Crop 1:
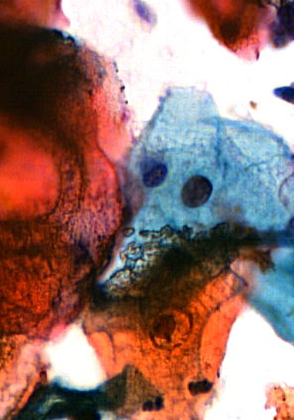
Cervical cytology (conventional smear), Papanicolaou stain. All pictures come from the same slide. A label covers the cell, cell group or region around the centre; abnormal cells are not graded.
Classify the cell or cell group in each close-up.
Read as normal cells (NILM).
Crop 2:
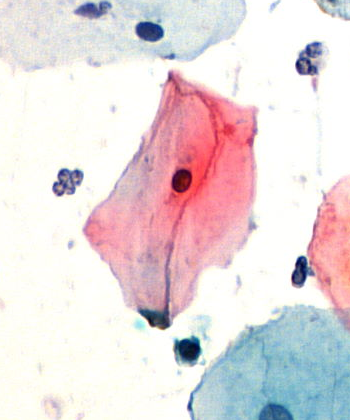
Interpretation: normal cells (NILM).
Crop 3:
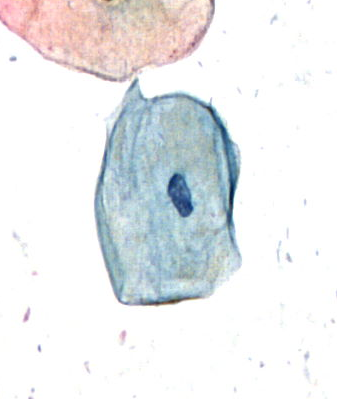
Classified as normal cells (NILM).
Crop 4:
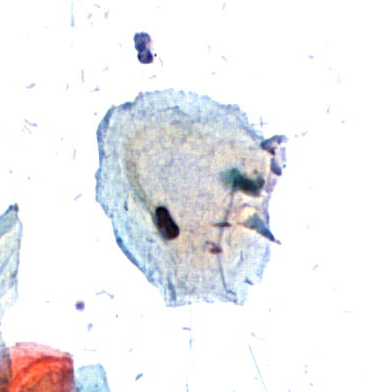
Read as normal cells (NILM).